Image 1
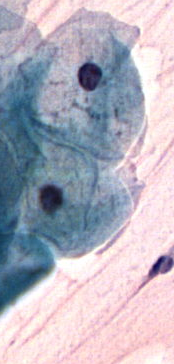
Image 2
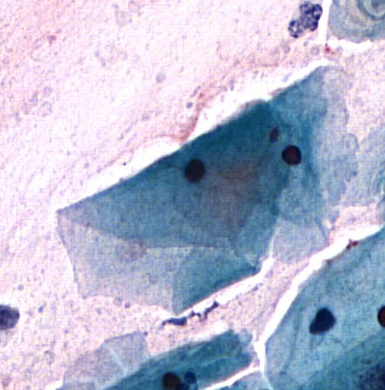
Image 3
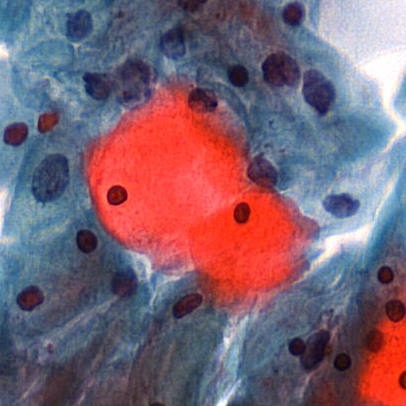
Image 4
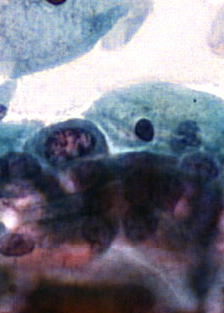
Cervical cytology (conventional smear), Papanicolaou stain.
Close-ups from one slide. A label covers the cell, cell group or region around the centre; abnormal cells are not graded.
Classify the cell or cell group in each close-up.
Image 1: no epithelial abnormality (NILM)
Image 2: no epithelial abnormality (NILM)
Image 3: no epithelial abnormality (NILM)
Image 4: abnormal cells (epithelial cell abnormality)